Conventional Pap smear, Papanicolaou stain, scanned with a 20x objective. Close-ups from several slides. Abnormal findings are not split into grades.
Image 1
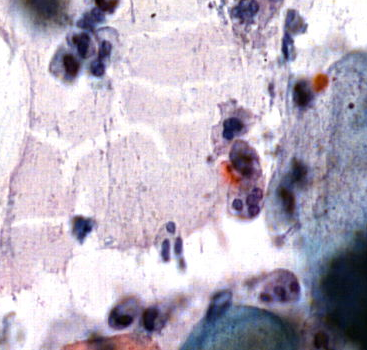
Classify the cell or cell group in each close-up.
Interpretation: unsuitable for assessment.
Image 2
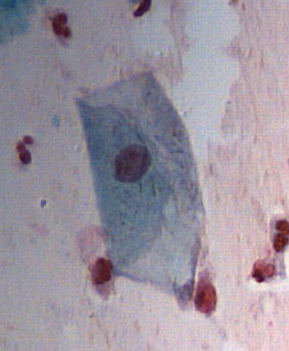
Seen here: negative for intraepithelial lesion or malignancy (NILM).
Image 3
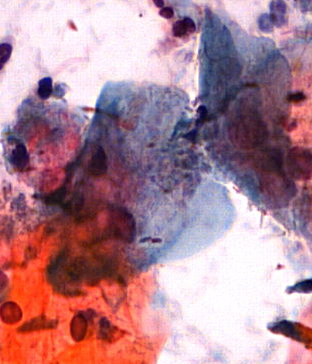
Read as unsuitable for assessment.
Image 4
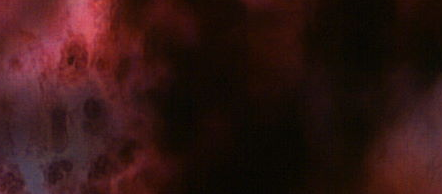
Unsuitable for assessment.